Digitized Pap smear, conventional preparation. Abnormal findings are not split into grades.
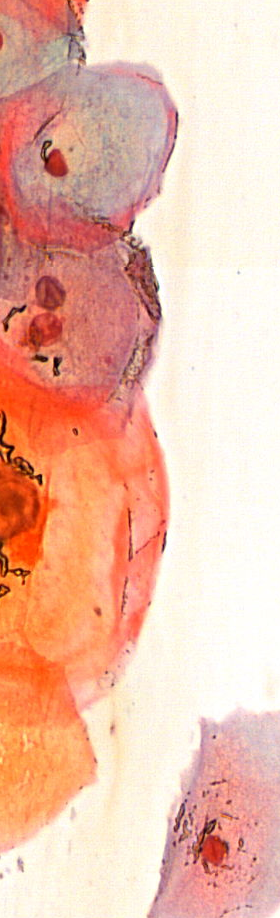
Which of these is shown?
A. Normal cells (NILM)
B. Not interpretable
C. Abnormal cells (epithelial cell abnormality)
B. Not interpretable